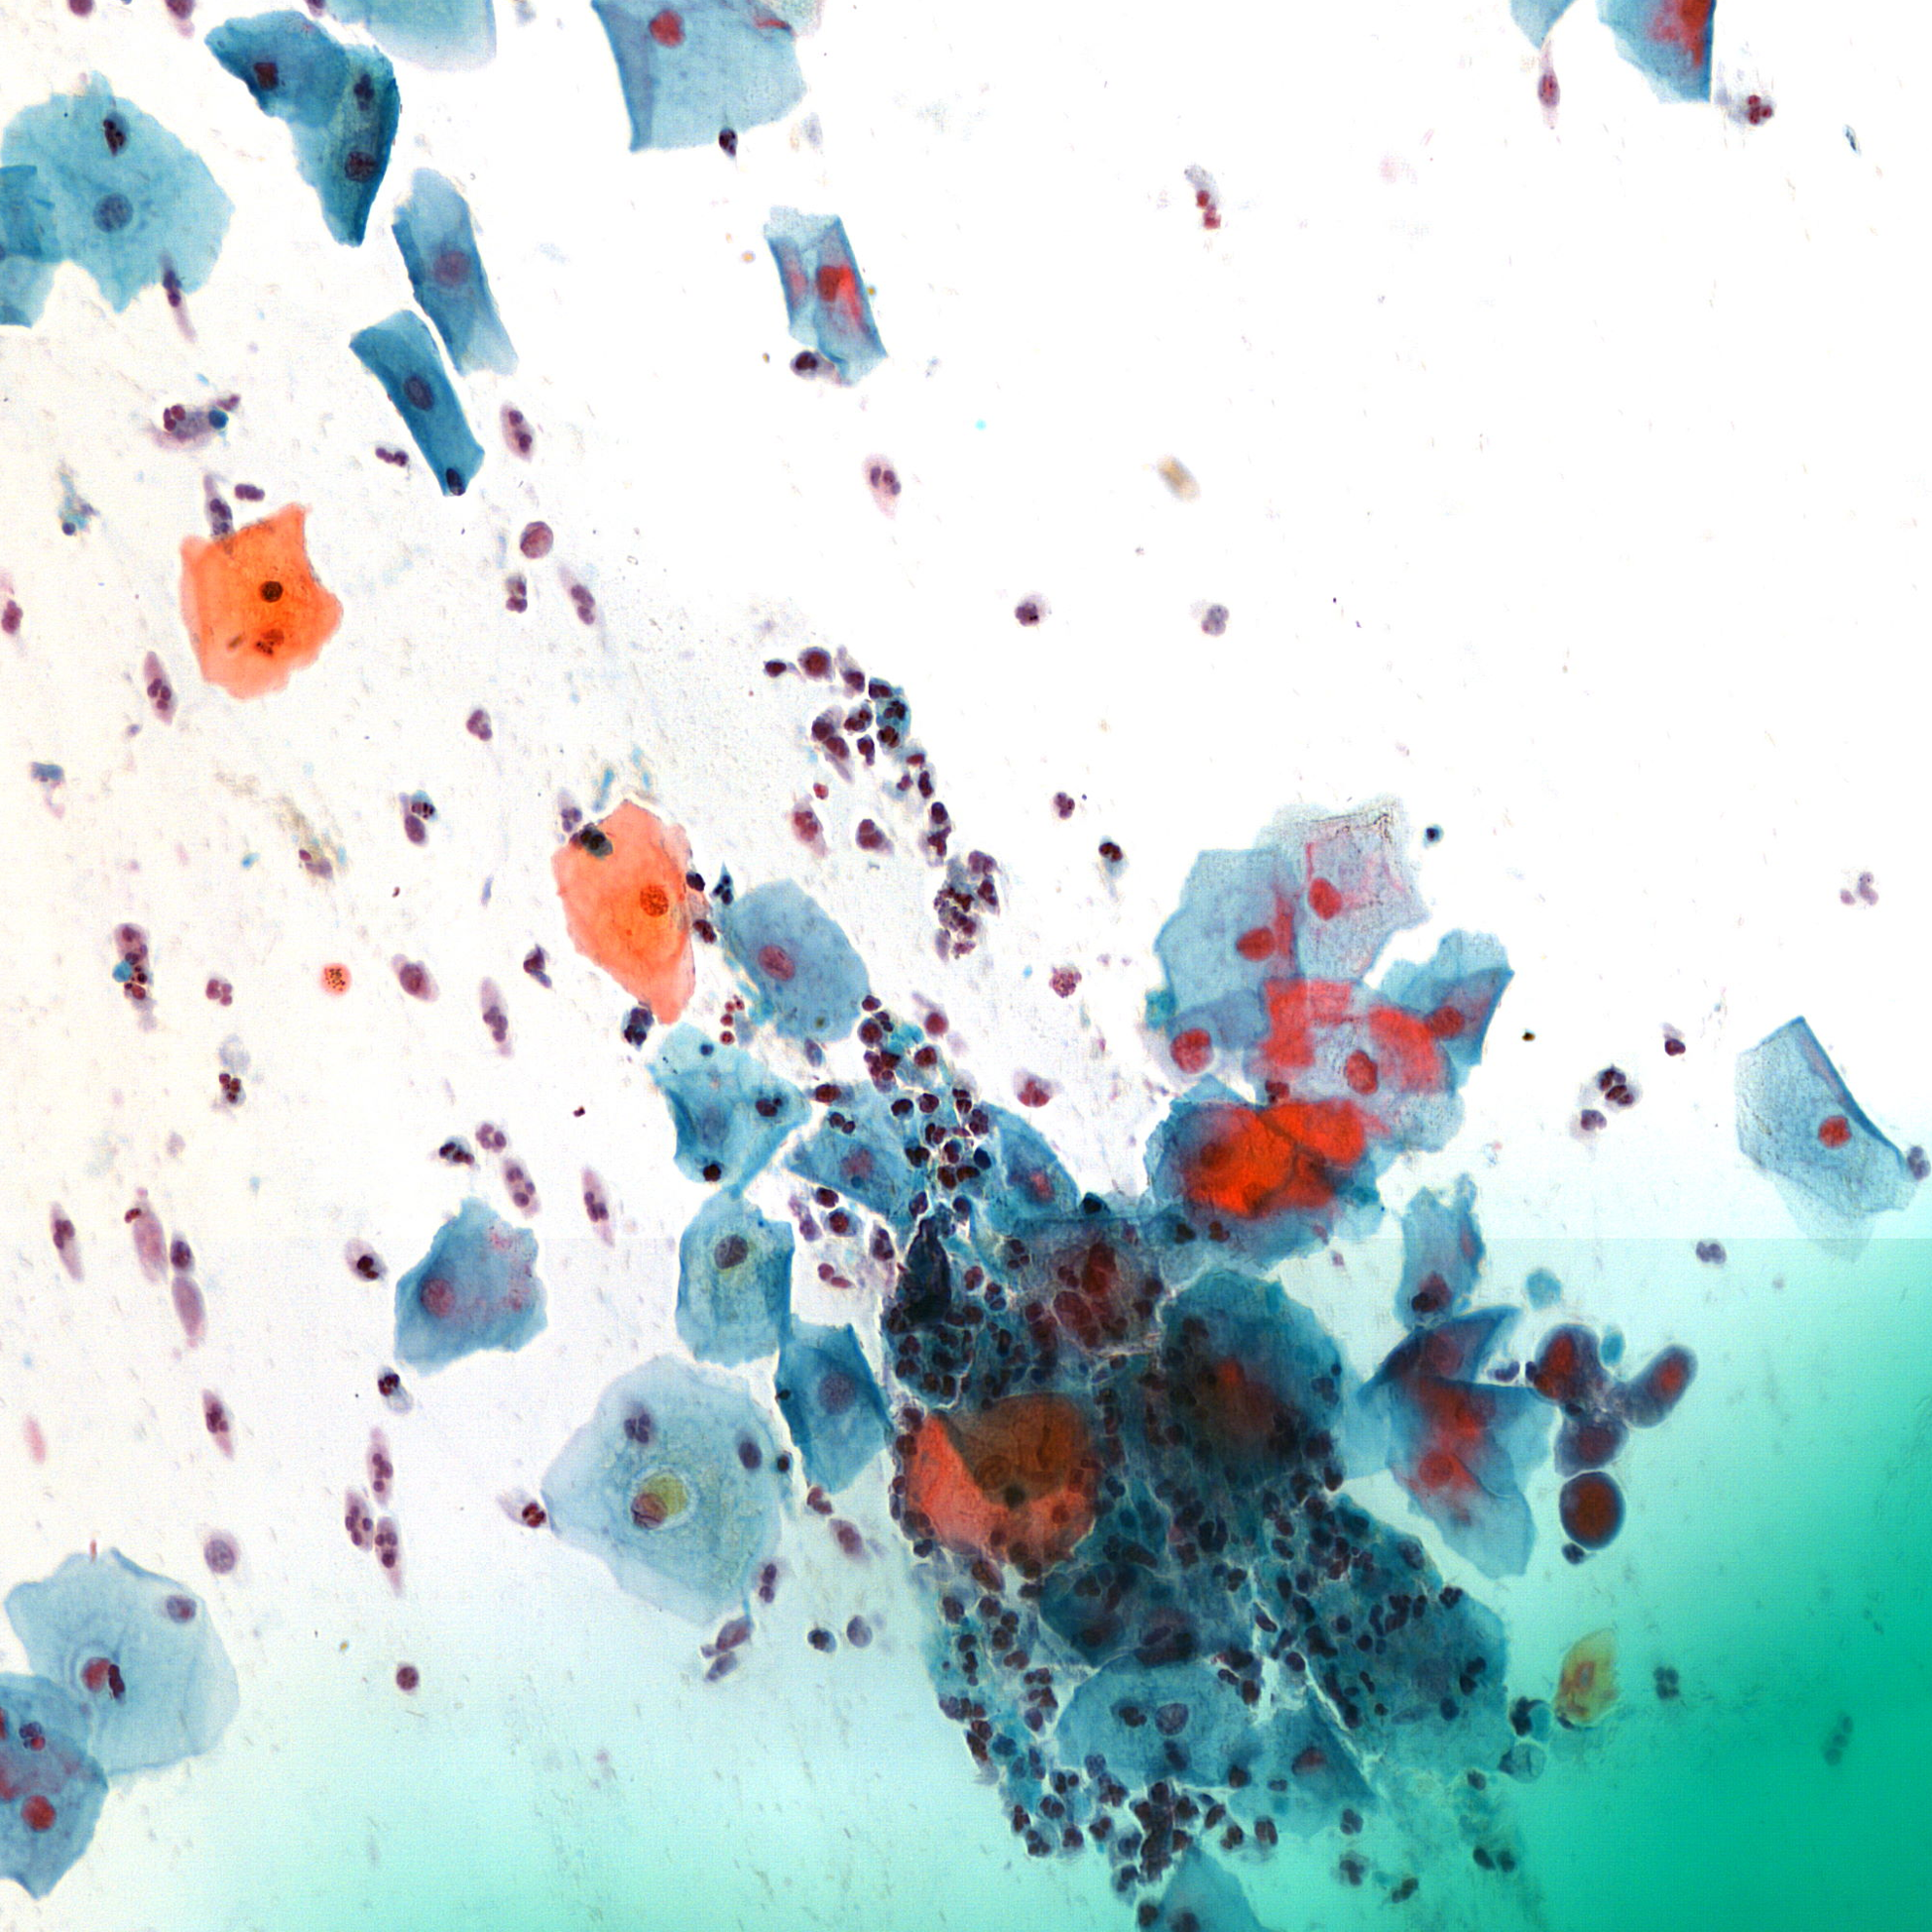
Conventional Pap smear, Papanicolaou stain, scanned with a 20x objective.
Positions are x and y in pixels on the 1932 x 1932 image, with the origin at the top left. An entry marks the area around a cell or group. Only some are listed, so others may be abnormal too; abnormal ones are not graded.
Normal, NILM: x=698, y=85; x=304, y=161; x=151, y=211; x=827, y=295; x=260, y=597; x=1228, y=944; x=1454, y=995; x=729, y=1103; x=464, y=1291; x=1395, y=1428; x=660, y=1485; x=1009, y=1487; x=151, y=1694